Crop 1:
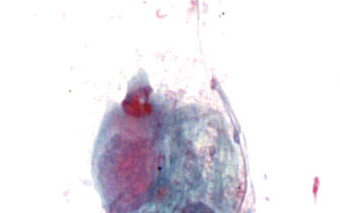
Digitized Pap smear, conventional preparation.
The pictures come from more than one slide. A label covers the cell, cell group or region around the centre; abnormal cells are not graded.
{"screening_result": "not interpretable"}
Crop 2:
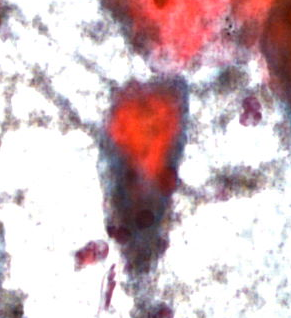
{"screening_result": "not interpretable"}
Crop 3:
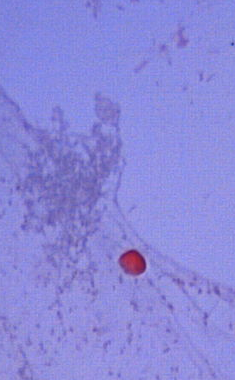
{"screening_result": "not interpretable"}
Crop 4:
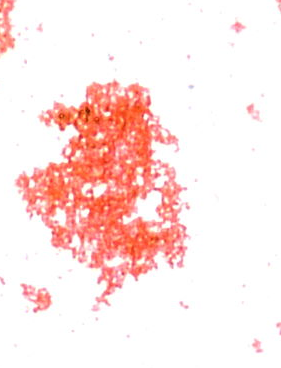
{"screening_result": "not interpretable"}
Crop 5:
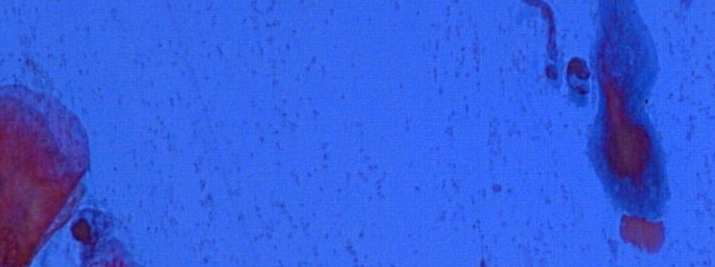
{"screening_result": "not interpretable"}
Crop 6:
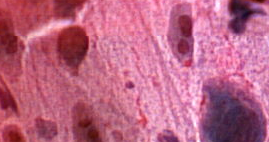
{"screening_result": "not interpretable"}
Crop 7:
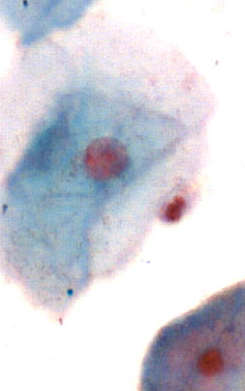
{"screening_result": "normal cells (NILM)"}
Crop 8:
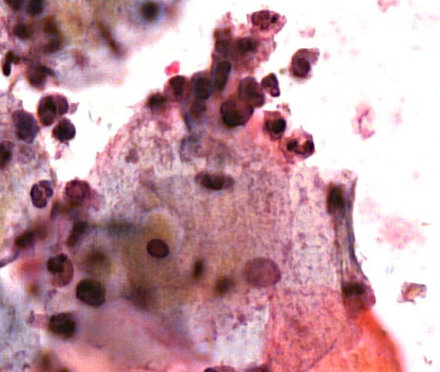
{"screening_result": "normal cells (NILM)"}